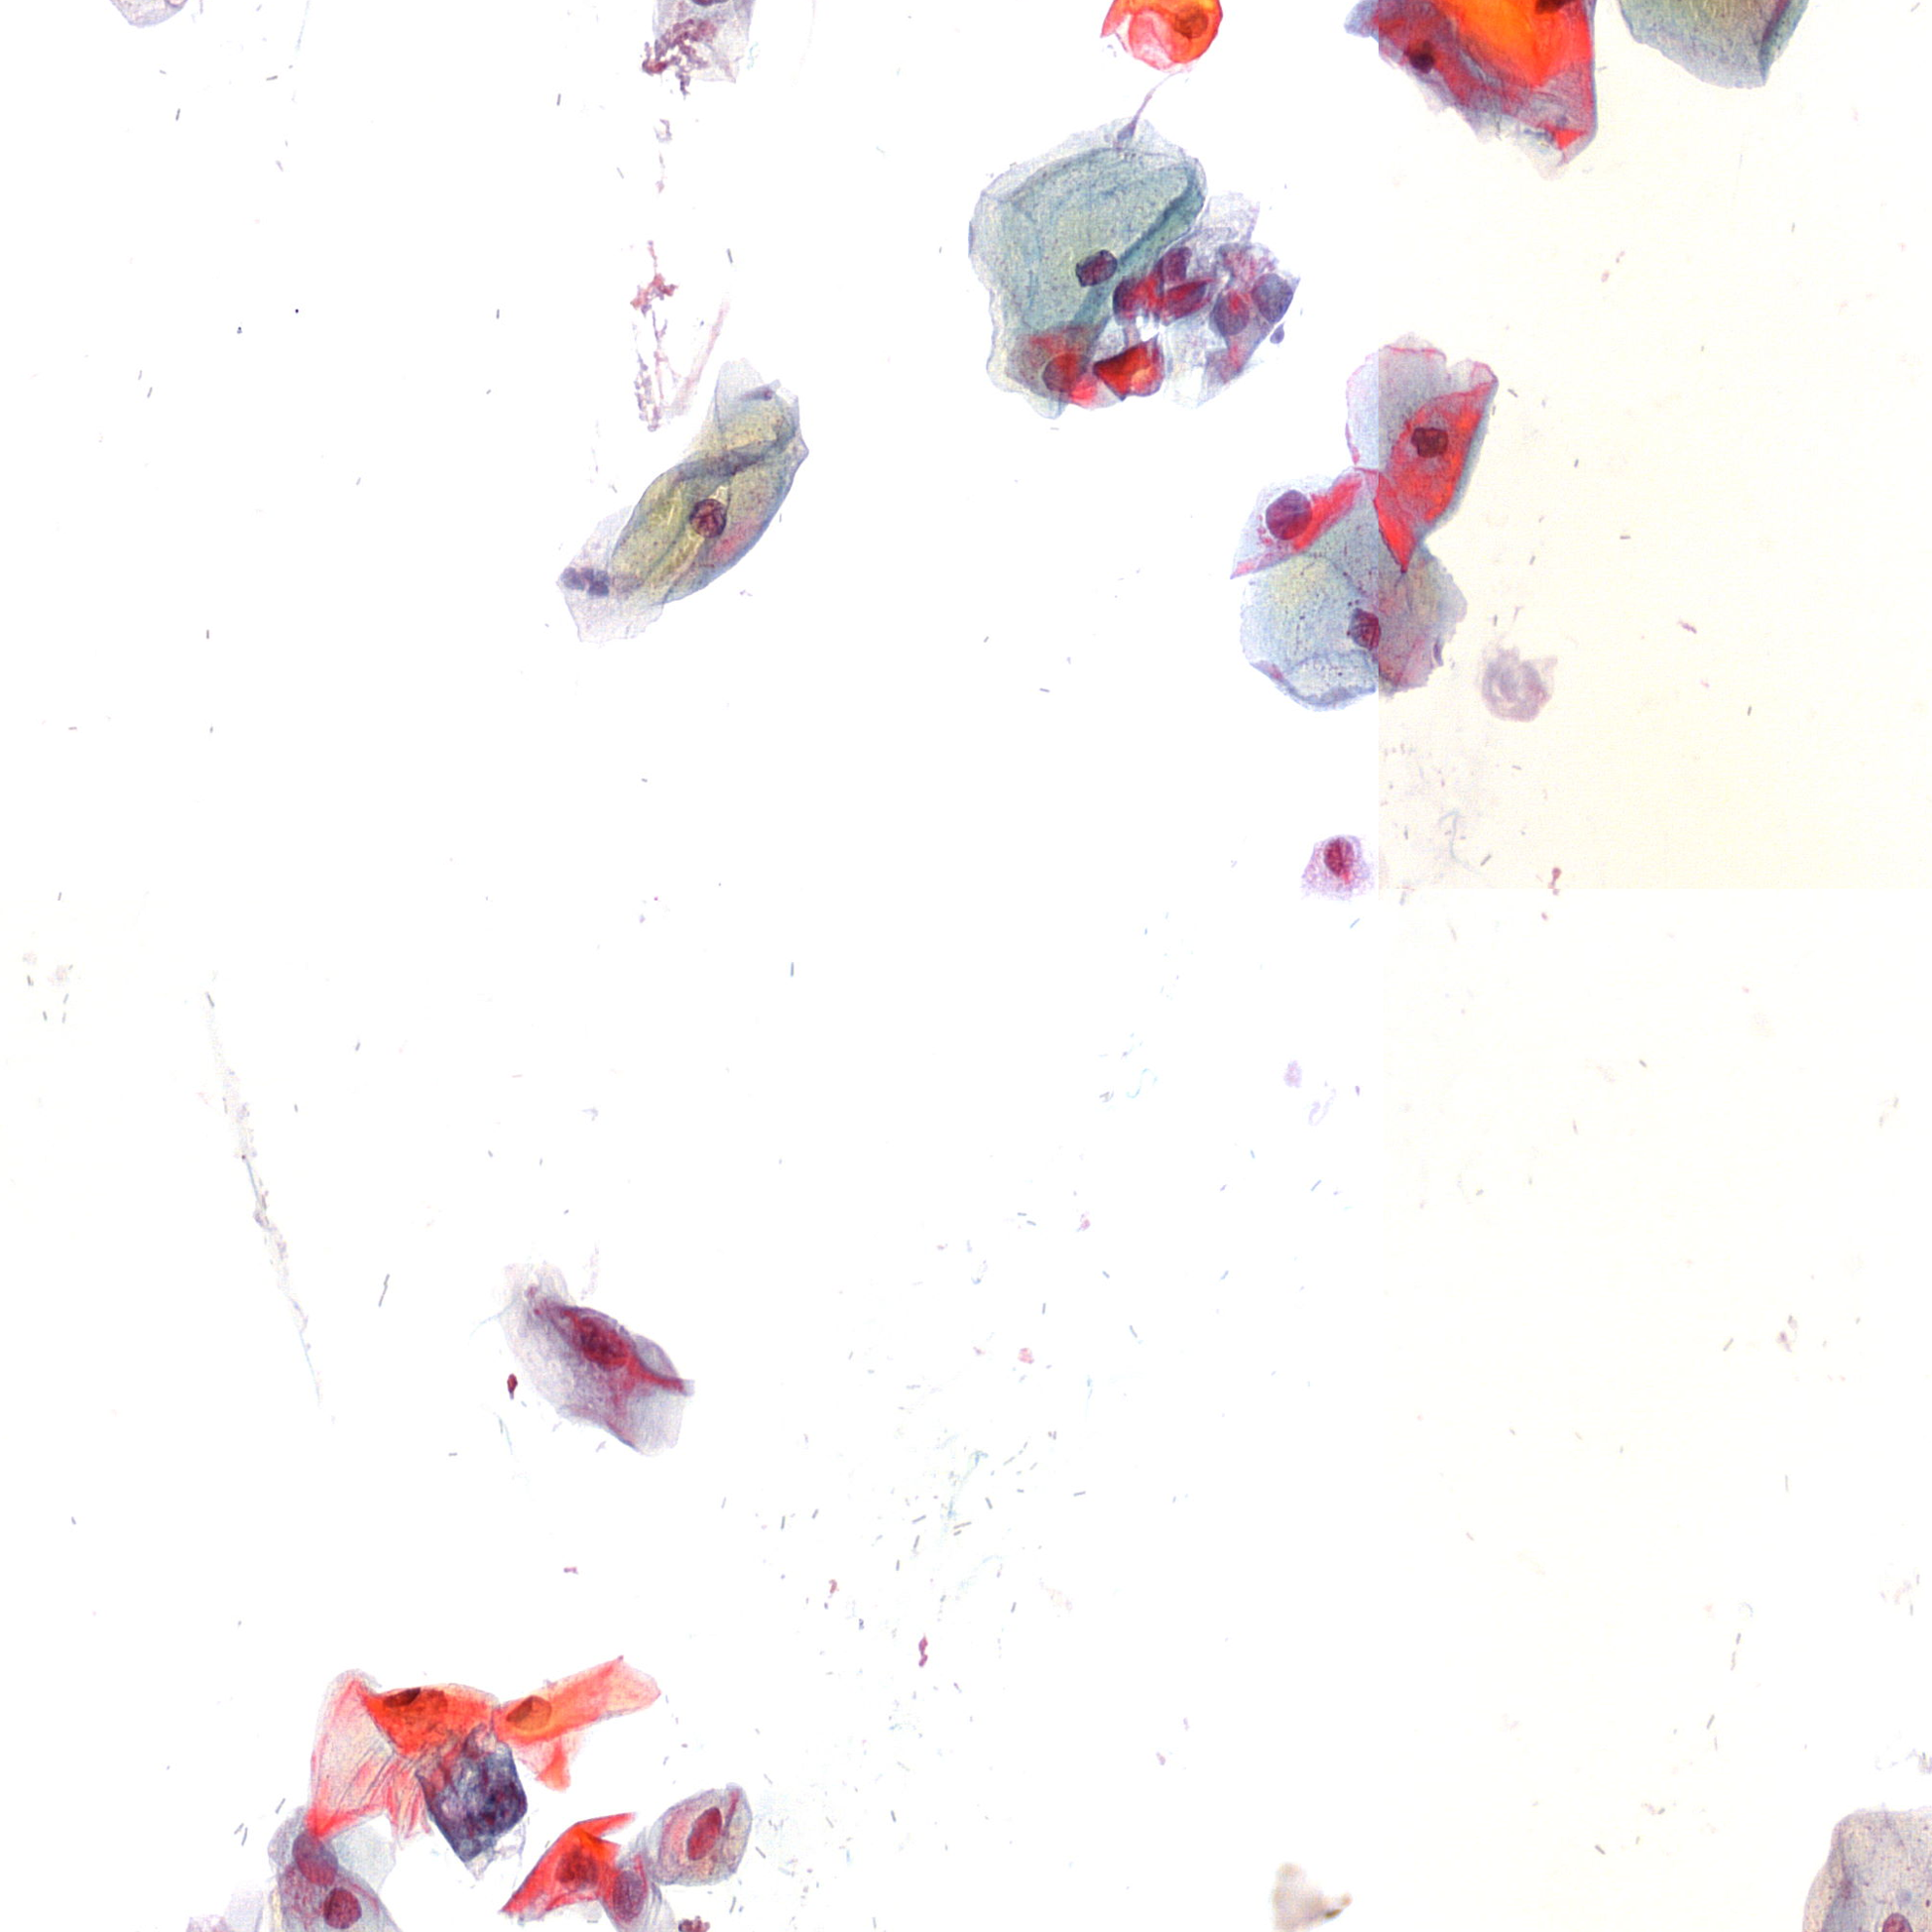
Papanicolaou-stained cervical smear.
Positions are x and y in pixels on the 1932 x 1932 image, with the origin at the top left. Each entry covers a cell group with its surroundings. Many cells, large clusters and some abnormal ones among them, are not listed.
Normal cells (NILM): x=704, y=502; x=1305, y=669
Not interpretable: x=646, y=1426